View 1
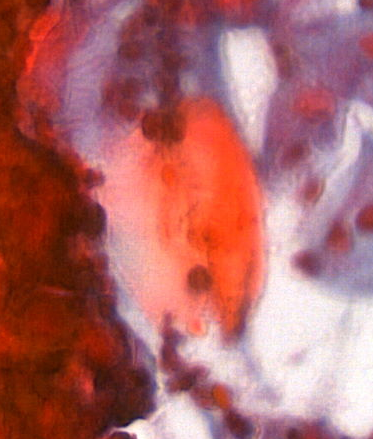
Conventional Pap smear, Papanicolaou stain, scanned with a 20x objective.
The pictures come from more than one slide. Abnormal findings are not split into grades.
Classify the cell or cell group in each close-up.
Classified as not interpretable.
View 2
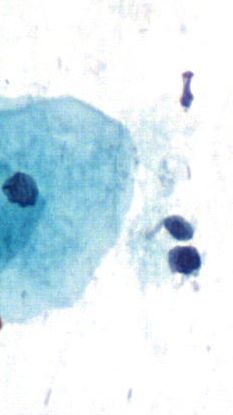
Normal, NILM.
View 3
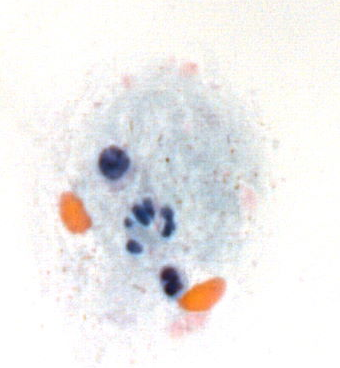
Seen here: not interpretable.
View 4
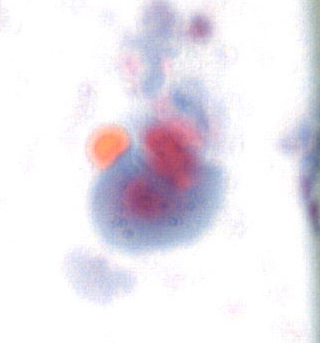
Interpretation: not interpretable.
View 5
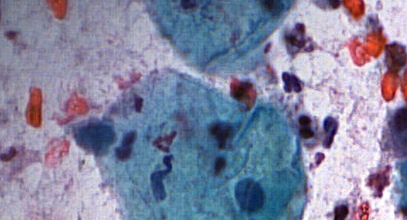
Interpretation: not interpretable.